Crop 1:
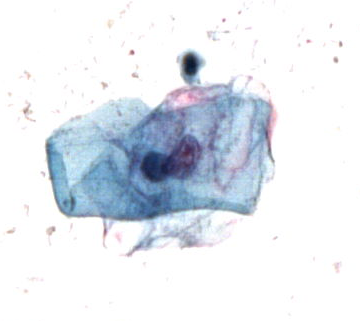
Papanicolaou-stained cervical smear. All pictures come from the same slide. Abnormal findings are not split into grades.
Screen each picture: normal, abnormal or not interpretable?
No epithelial abnormality (NILM).
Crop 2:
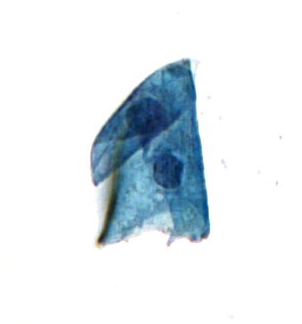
Seen here: no epithelial abnormality (NILM).
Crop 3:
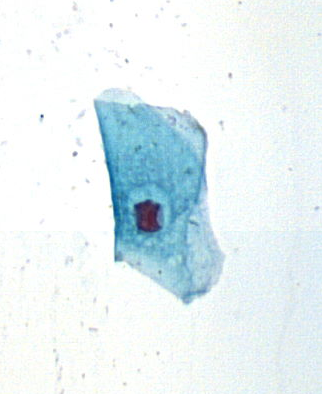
No epithelial abnormality (NILM).
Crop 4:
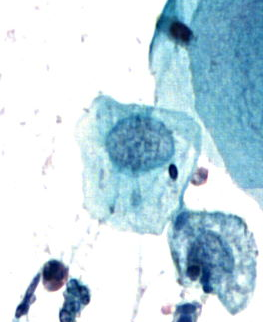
Abnormal cells (epithelial cell abnormality).